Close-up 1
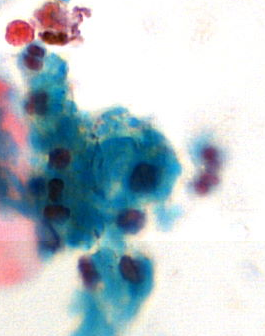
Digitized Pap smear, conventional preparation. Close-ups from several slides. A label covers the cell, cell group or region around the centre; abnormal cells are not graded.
Interpretation: normal cells (NILM).
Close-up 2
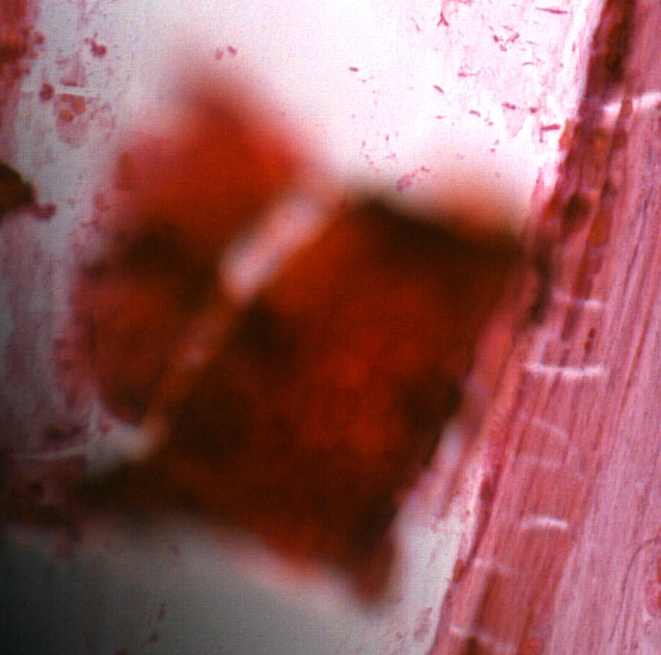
Seen here: not interpretable.
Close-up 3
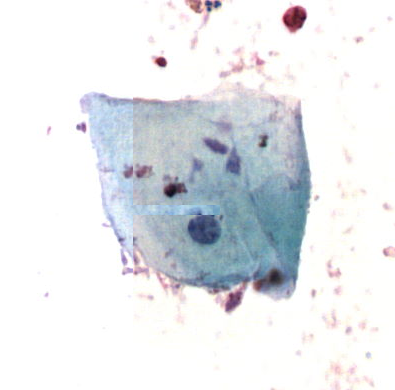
Classified as normal cells (NILM).
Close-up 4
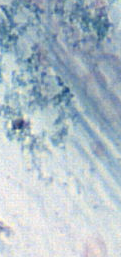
Read as not interpretable.
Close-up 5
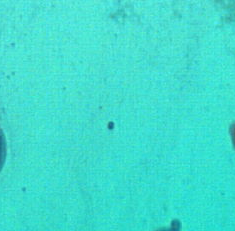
Not interpretable.
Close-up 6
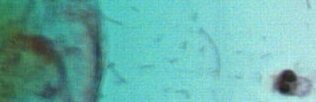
Interpretation: abnormal cells (epithelial cell abnormality).